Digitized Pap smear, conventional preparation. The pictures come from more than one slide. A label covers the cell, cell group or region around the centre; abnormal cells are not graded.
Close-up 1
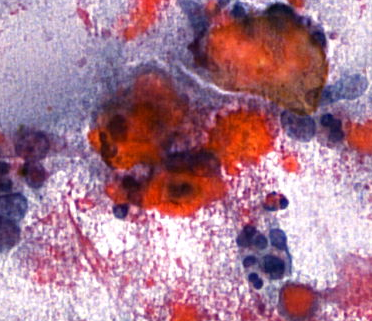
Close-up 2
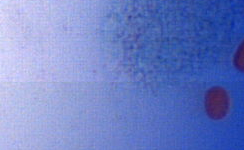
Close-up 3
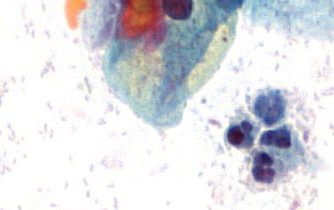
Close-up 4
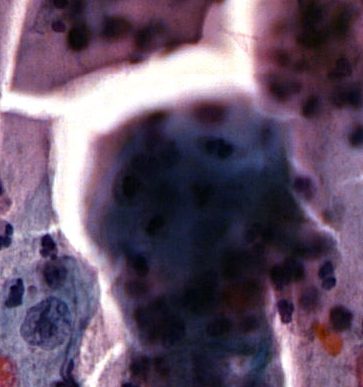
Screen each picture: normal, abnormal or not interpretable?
Close-up 1: epithelial cell abnormality
Close-up 2: not interpretable
Close-up 3: not interpretable
Close-up 4: epithelial cell abnormality